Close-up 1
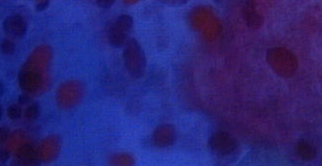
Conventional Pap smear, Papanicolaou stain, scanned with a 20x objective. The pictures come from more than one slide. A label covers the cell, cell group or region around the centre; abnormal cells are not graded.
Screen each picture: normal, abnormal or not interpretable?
Classified as unsuitable for assessment.
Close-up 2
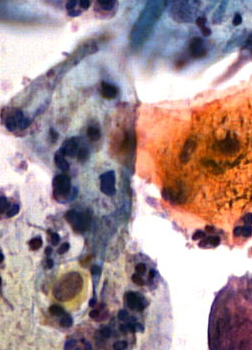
Normal, NILM.
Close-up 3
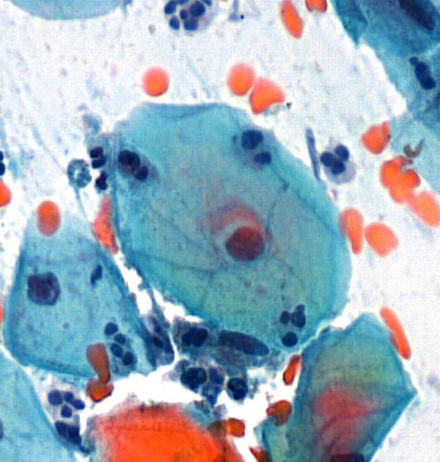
Seen here: normal, NILM.
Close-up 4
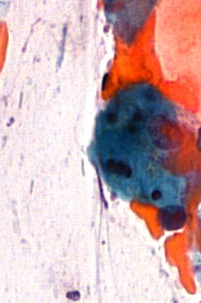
Read as unsuitable for assessment.
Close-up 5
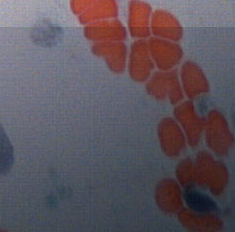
Unsuitable for assessment.
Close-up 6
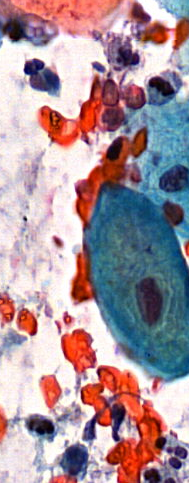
Seen here: unsuitable for assessment.